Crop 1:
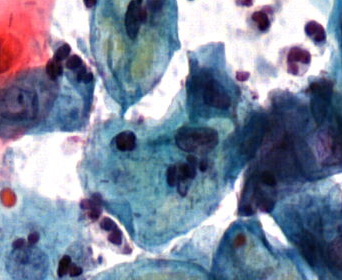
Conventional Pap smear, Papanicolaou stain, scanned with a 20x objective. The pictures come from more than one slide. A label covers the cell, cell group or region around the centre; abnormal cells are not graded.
Interpretation: normal, NILM.
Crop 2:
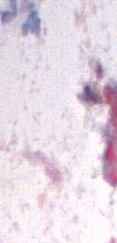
Read as unsuitable for assessment.
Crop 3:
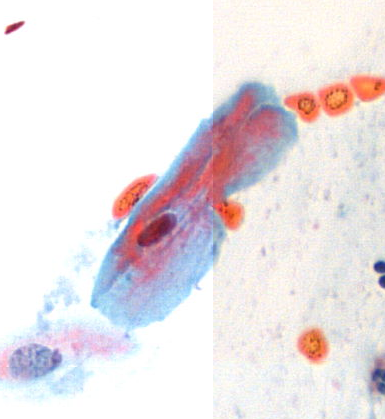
Normal, NILM.
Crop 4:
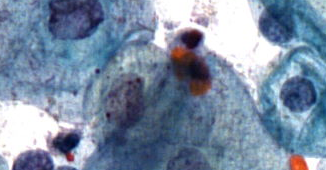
Classified as epithelial cell abnormality.
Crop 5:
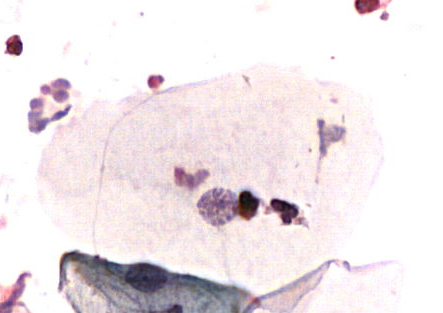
Read as normal, NILM.